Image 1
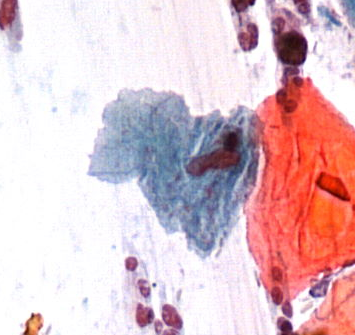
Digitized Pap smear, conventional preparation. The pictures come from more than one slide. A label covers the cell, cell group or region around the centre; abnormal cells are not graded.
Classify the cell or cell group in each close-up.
Classified as not suitable for evaluation.
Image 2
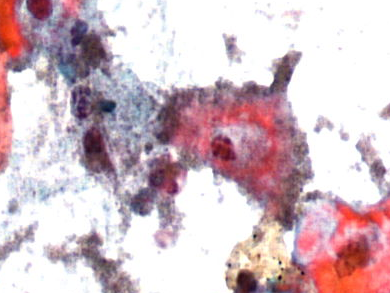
Not suitable for evaluation.
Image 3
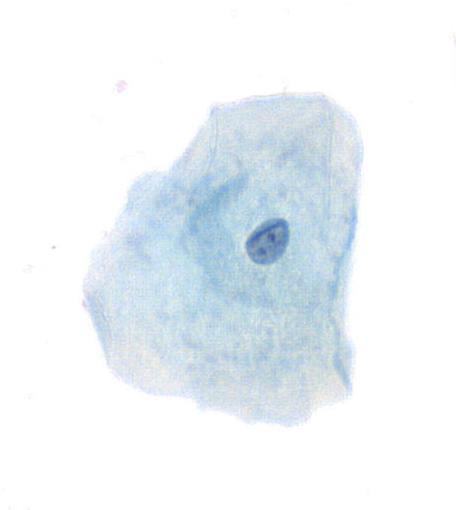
No epithelial abnormality (NILM).
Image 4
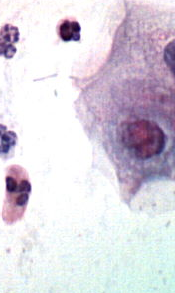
Interpretation: epithelial cell abnormality.
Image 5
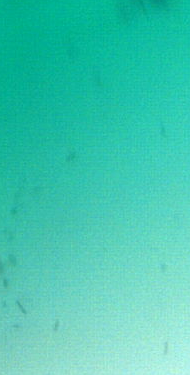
Interpretation: not suitable for evaluation.
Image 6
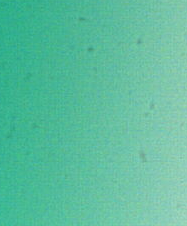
Classified as not suitable for evaluation.